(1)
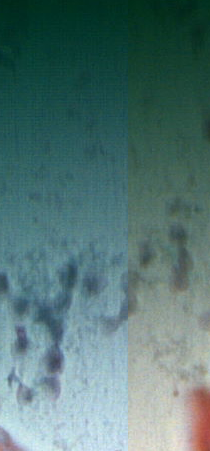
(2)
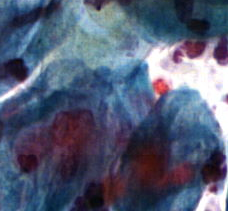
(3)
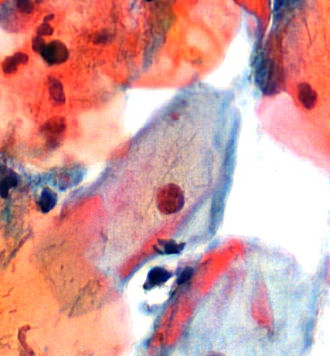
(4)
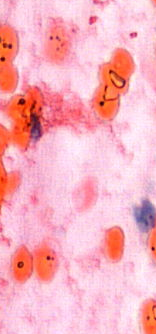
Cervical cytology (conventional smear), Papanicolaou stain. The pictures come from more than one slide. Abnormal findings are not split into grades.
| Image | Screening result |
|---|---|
| 1 | unsuitable for assessment |
| 2 | abnormal cells (epithelial cell abnormality) |
| 3 | normal cells (NILM) |
| 4 | unsuitable for assessment |